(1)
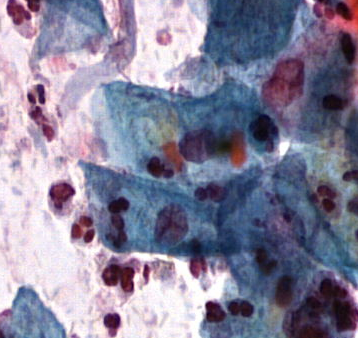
Conventional Pap smear, Papanicolaou stain, scanned with a 20x objective.
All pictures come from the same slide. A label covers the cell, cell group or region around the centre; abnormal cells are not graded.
Negative for intraepithelial lesion or malignancy (NILM).
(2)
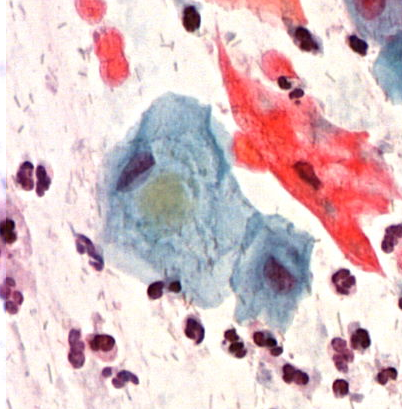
Read as negative for intraepithelial lesion or malignancy (NILM).
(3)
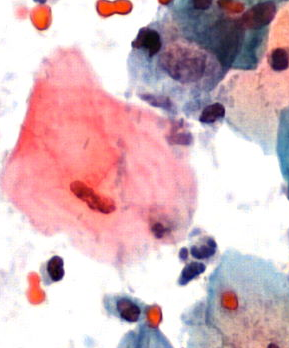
Negative for intraepithelial lesion or malignancy (NILM).
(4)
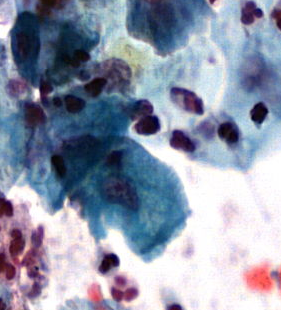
Read as abnormal epithelial cells.
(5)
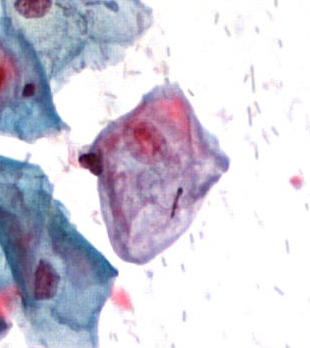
Interpretation: negative for intraepithelial lesion or malignancy (NILM).